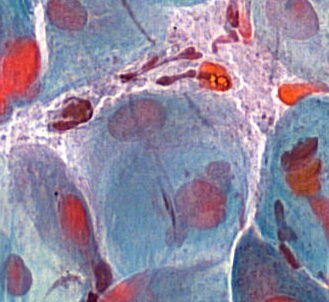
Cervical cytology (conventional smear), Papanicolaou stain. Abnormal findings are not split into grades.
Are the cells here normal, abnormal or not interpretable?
Read as abnormal cells (epithelial cell abnormality).